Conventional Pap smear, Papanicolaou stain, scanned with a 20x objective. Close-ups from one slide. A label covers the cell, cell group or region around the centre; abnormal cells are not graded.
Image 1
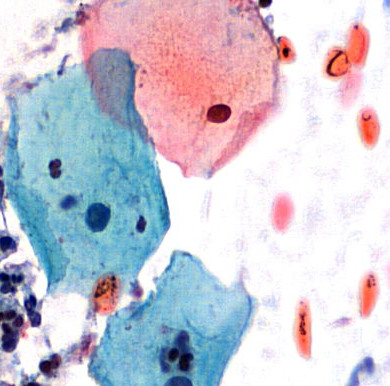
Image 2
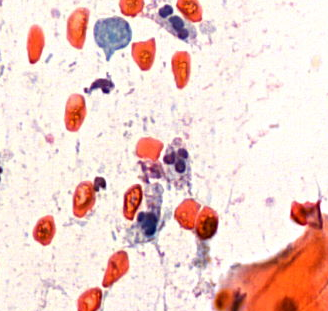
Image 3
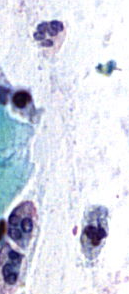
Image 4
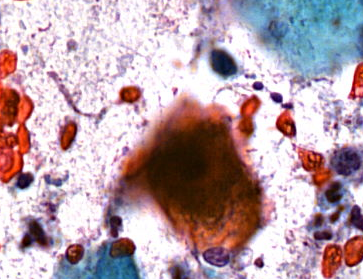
Image 1: no epithelial abnormality (NILM)
Image 2: unsuitable for assessment
Image 3: unsuitable for assessment
Image 4: unsuitable for assessment